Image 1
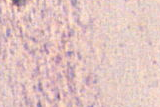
Digitized Pap smear, conventional preparation.
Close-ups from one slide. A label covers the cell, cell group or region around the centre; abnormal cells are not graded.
Unsuitable for assessment.
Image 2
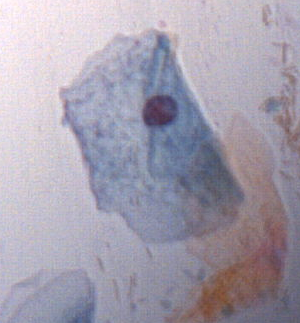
Read as normal cells (NILM).
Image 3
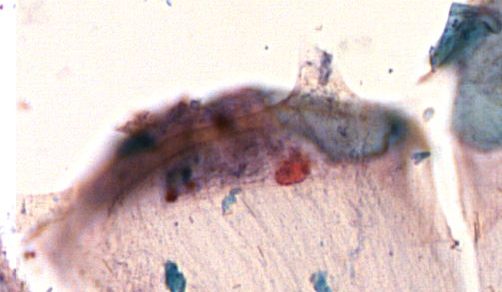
Seen here: normal cells (NILM).
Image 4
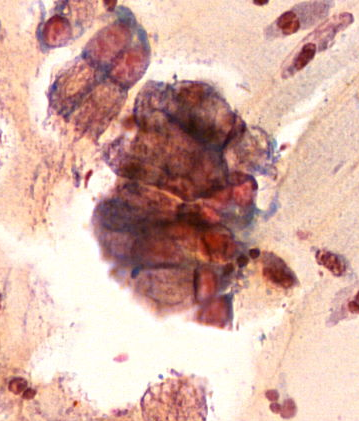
Classified as normal cells (NILM).
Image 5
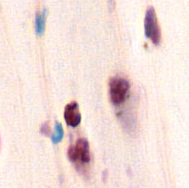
Read as unsuitable for assessment.